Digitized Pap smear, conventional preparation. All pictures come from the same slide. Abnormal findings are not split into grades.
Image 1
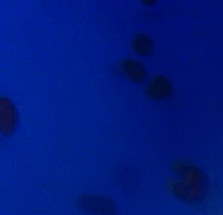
Interpretation: unsuitable for assessment.
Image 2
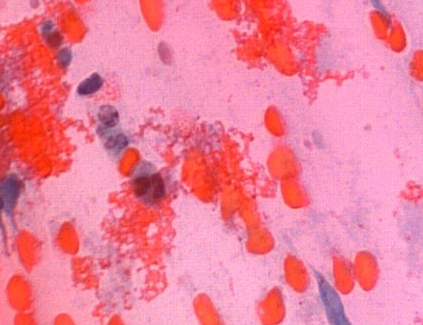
Read as unsuitable for assessment.
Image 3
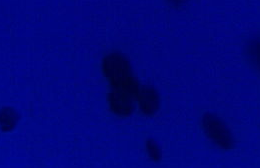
Unsuitable for assessment.
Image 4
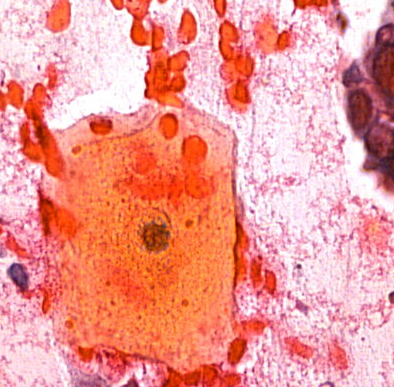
Seen here: negative for intraepithelial lesion or malignancy (NILM).